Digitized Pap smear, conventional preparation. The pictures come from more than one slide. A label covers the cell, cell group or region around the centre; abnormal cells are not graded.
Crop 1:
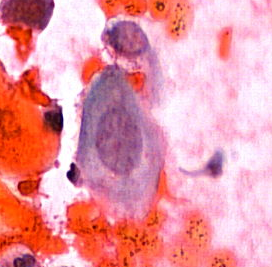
Abnormal cells (epithelial cell abnormality).
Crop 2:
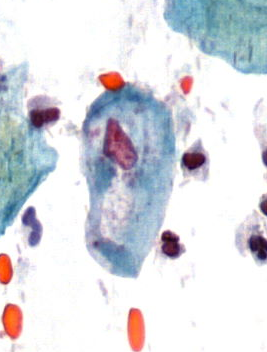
Classified as abnormal cells (epithelial cell abnormality).
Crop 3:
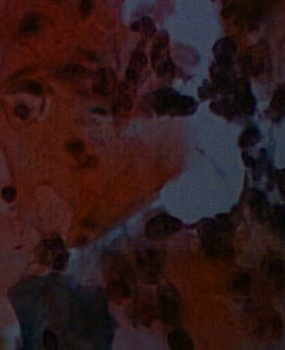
Classified as normal cells (NILM).
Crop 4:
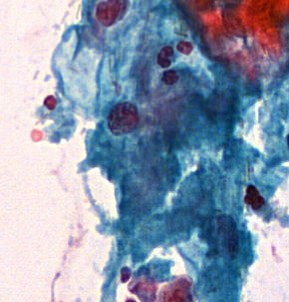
Read as abnormal cells (epithelial cell abnormality).